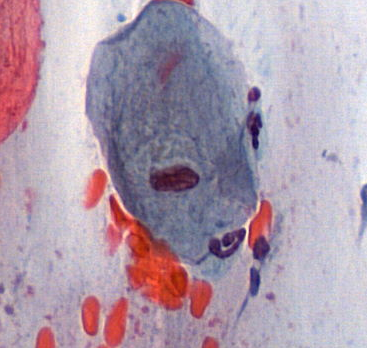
Digitized Pap smear, conventional preparation.
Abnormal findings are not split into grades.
Interpretation: normal, NILM.